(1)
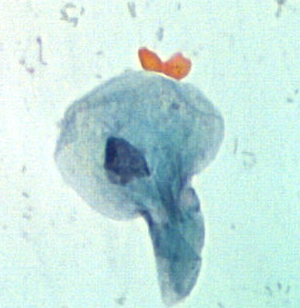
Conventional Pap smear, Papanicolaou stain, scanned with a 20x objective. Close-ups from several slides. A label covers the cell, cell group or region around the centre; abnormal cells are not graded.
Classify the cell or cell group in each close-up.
Interpretation: abnormal epithelial cells.
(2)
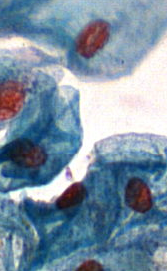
Seen here: negative for intraepithelial lesion or malignancy (NILM).
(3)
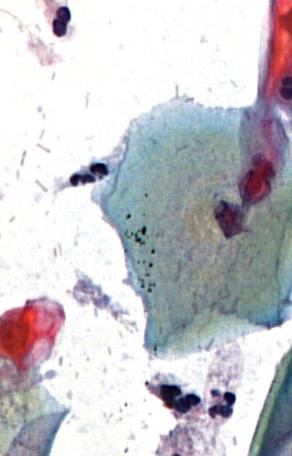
Interpretation: unsuitable for assessment.
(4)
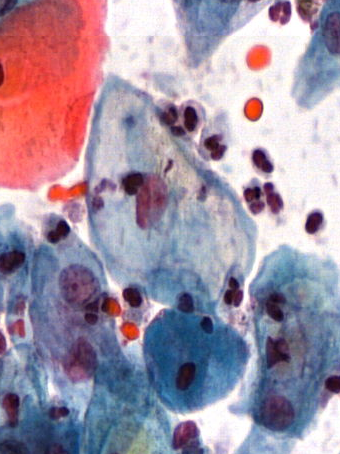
Interpretation: negative for intraepithelial lesion or malignancy (NILM).
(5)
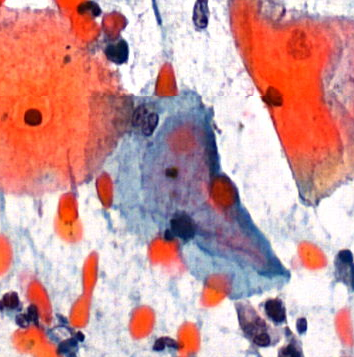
Read as negative for intraepithelial lesion or malignancy (NILM).
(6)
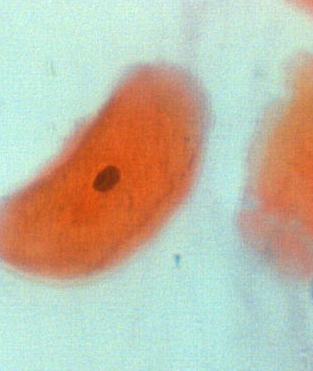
Seen here: negative for intraepithelial lesion or malignancy (NILM).